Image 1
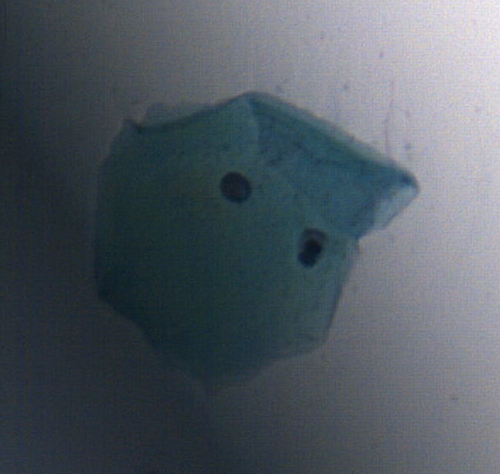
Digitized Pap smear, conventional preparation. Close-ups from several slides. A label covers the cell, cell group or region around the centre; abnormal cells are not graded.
Seen here: not interpretable.
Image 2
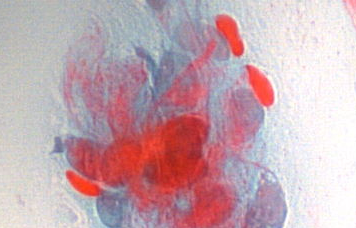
Seen here: abnormal cells (epithelial cell abnormality).
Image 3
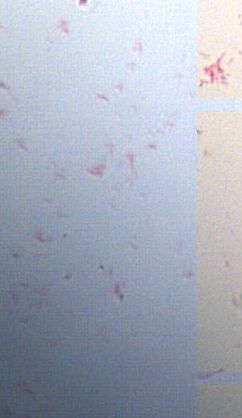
Classified as not interpretable.
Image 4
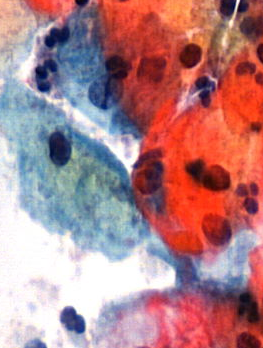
Classified as normal cells (NILM).
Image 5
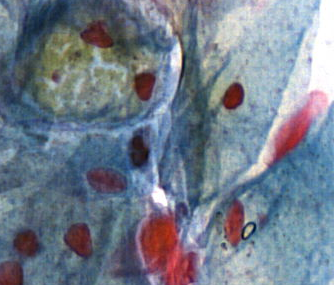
Seen here: normal cells (NILM).
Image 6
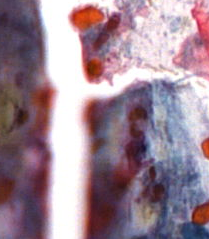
Read as not interpretable.
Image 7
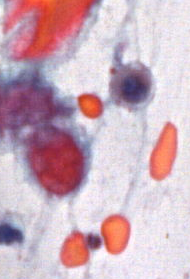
Interpretation: abnormal cells (epithelial cell abnormality).
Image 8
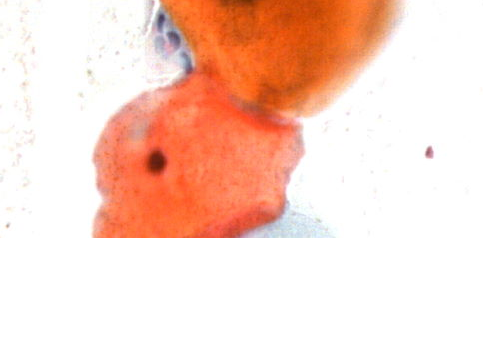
Interpretation: normal cells (NILM).